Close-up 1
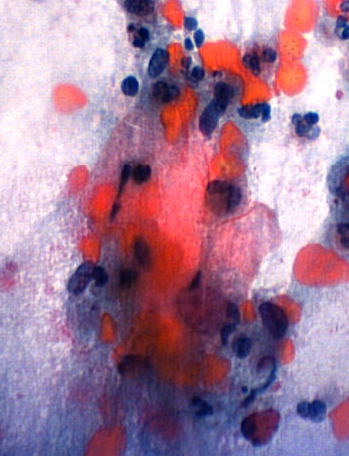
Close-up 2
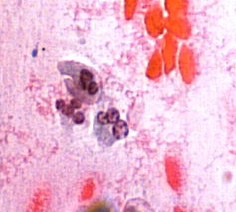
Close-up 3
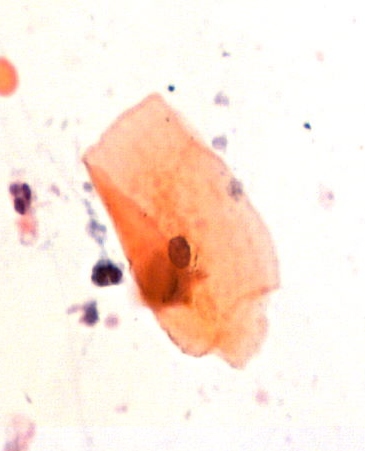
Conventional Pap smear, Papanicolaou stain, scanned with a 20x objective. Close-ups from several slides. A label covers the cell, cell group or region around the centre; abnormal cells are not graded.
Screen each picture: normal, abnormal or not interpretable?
Close-up 1: abnormal epithelial cells
Close-up 2: not interpretable
Close-up 3: no epithelial abnormality (NILM)